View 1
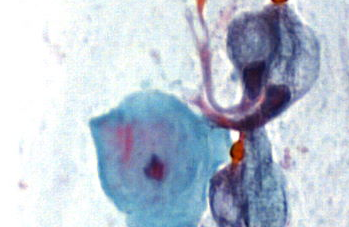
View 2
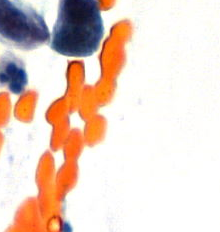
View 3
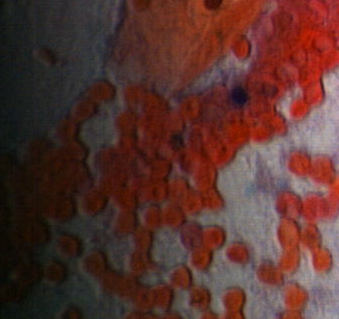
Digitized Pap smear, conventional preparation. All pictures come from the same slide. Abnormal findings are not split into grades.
View 1: normal, NILM
View 2: abnormal epithelial cells
View 3: unsuitable for assessment